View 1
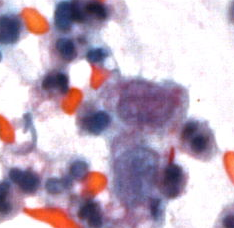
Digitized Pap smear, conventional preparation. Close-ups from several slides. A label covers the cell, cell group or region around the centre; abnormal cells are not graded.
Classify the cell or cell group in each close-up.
Classified as abnormal cells (epithelial cell abnormality).
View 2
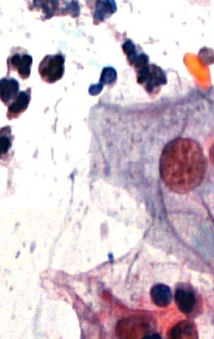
Interpretation: abnormal cells (epithelial cell abnormality).
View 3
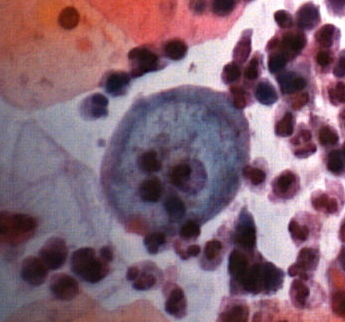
Read as normal cells (NILM).
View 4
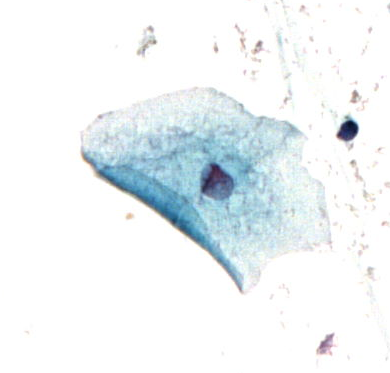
Normal cells (NILM).